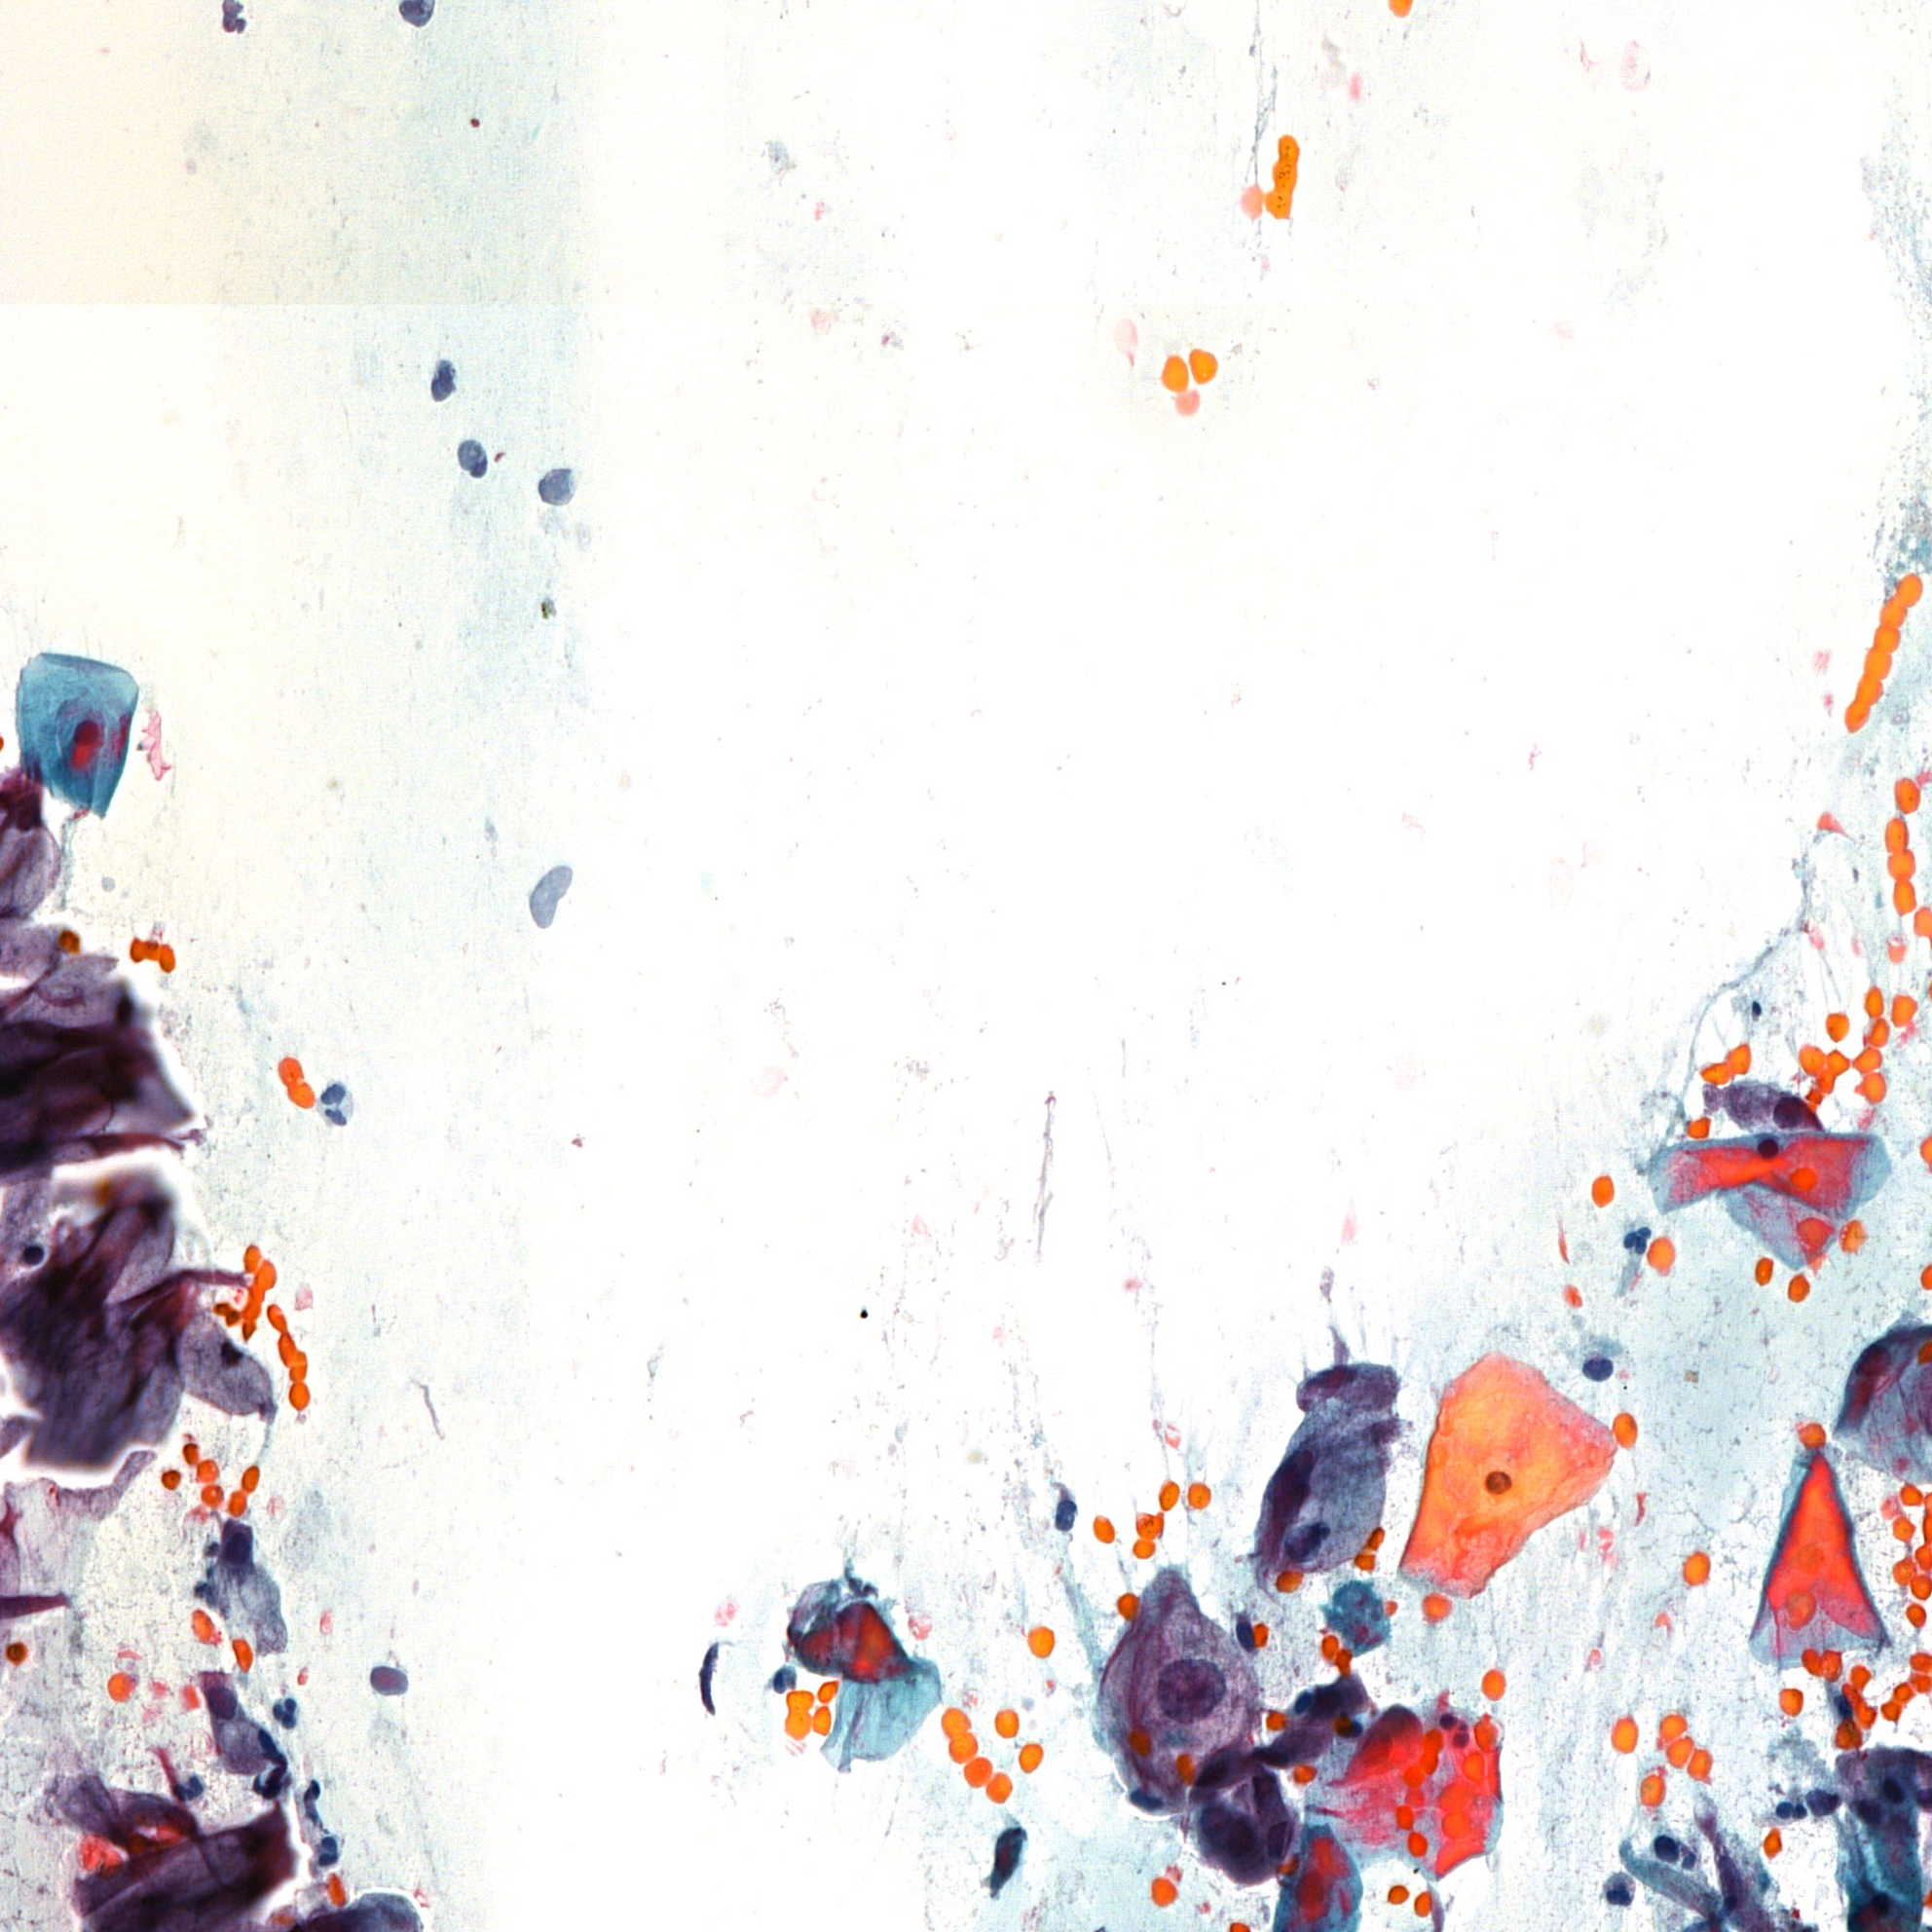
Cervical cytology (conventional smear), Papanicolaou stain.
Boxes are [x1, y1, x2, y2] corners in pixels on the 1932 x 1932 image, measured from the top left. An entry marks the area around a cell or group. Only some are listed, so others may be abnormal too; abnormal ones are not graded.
Epithelial cell abnormality: [1211, 1615, 1604, 1932]
Normal cells (NILM): [1800, 1257, 1932, 1491]